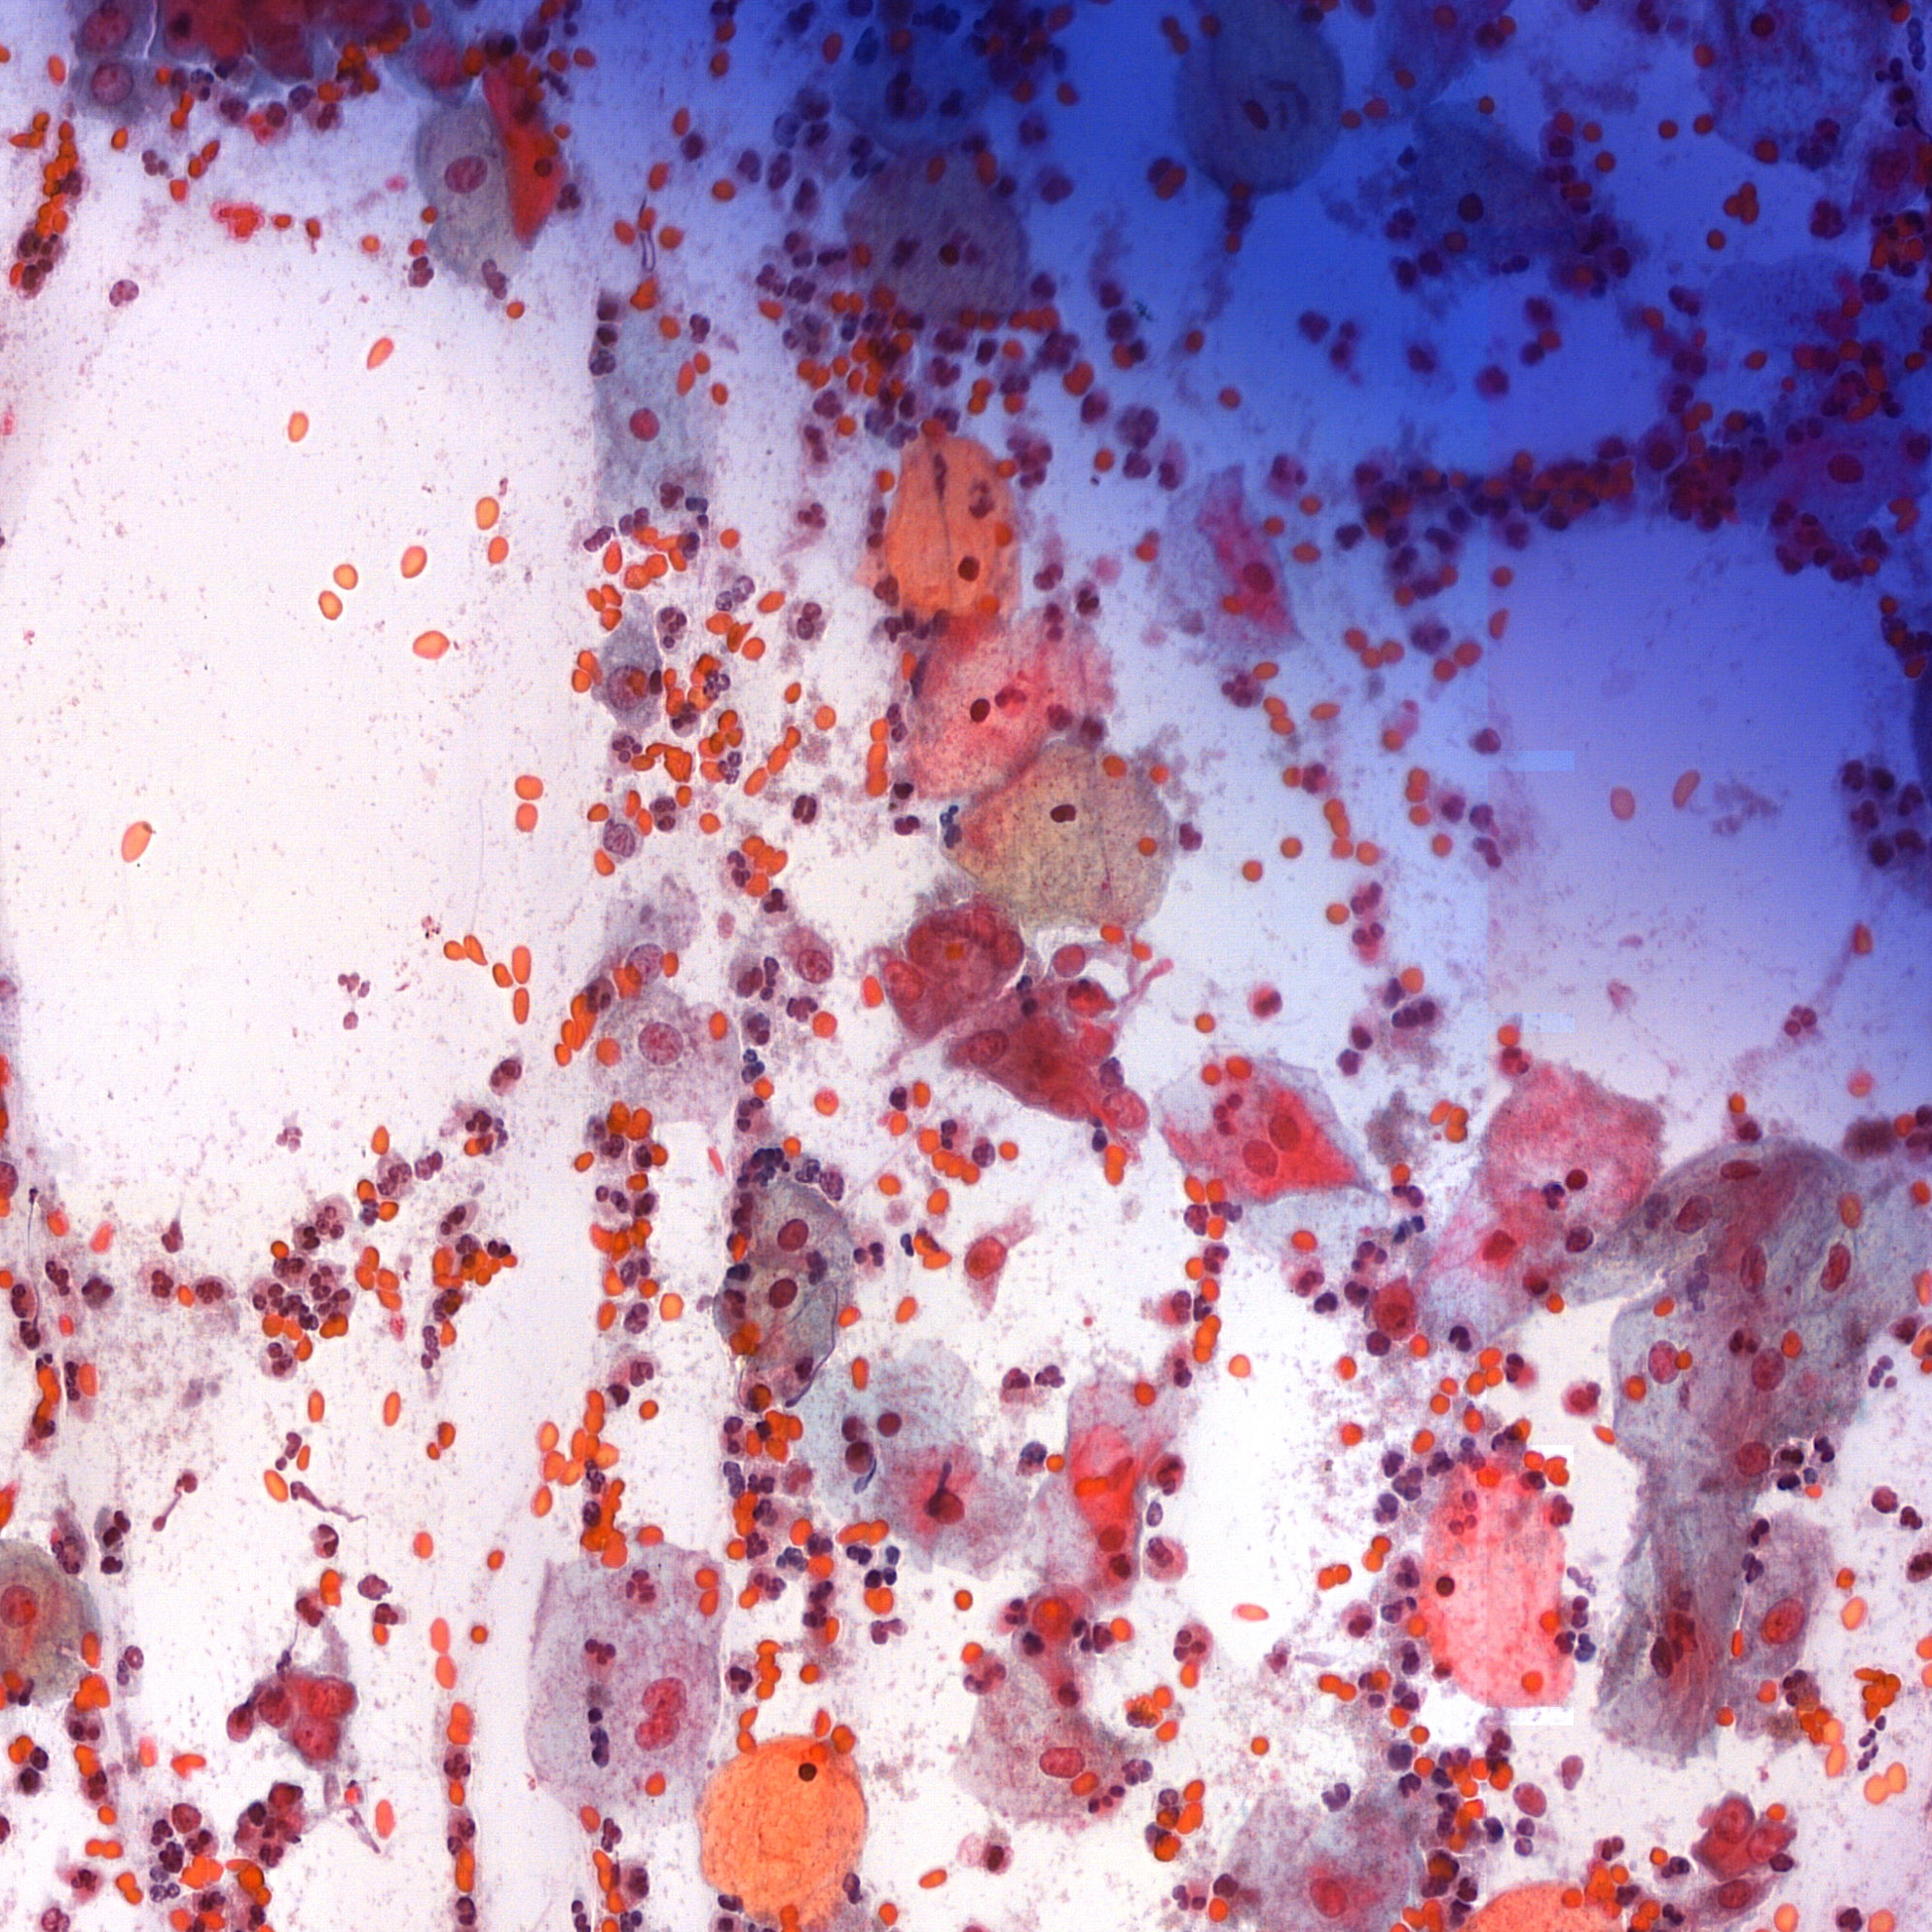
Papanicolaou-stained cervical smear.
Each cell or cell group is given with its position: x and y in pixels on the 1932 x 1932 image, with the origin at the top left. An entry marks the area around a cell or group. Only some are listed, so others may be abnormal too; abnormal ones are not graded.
- x=85, y=33: normal cells (NILM)
- x=958, y=530: normal cells (NILM)
- x=1276, y=1136: normal cells (NILM)
- x=1544, y=1277: normal cells (NILM)
- x=781, y=1303: normal cells (NILM)
- x=1470, y=1588: normal cells (NILM)
- x=1054, y=1756: abnormal epithelial cells
- x=199, y=1870: not interpretable
- x=1918, y=1907: not interpretable